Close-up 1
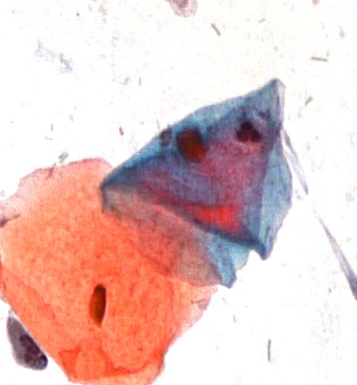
Digitized Pap smear, conventional preparation.
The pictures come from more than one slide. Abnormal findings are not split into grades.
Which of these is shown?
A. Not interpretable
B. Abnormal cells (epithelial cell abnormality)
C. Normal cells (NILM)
C. Normal cells (NILM)
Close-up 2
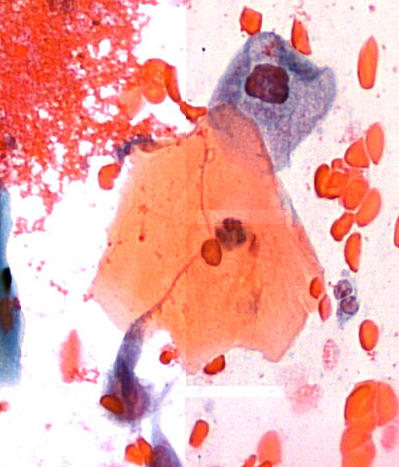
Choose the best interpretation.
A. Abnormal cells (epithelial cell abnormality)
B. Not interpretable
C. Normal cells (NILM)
A. Abnormal cells (epithelial cell abnormality)
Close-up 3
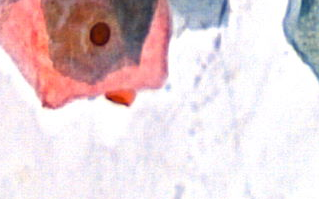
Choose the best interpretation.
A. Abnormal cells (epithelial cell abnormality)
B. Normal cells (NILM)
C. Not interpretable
B. Normal cells (NILM)